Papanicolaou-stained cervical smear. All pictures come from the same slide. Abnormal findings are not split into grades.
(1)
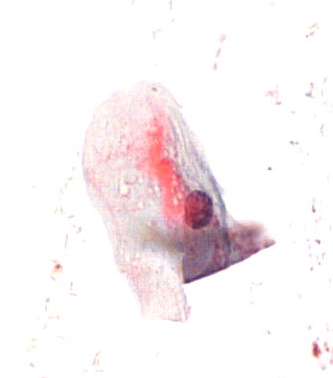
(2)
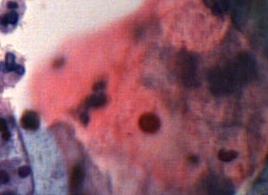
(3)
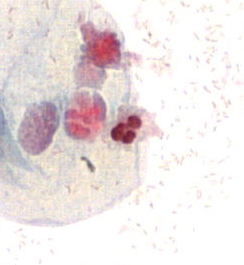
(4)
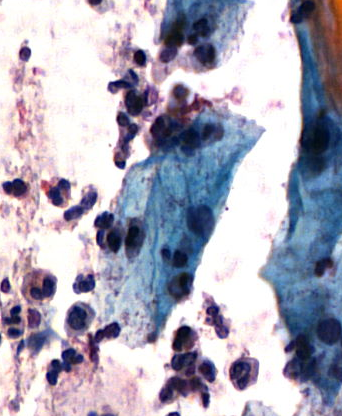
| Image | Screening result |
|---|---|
| 1 | no epithelial abnormality (NILM) |
| 2 | no epithelial abnormality (NILM) |
| 3 | no epithelial abnormality (NILM) |
| 4 | no epithelial abnormality (NILM) |